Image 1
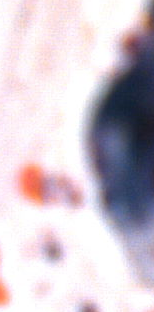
Digitized Pap smear, conventional preparation.
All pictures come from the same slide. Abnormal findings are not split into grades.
Read as not interpretable.
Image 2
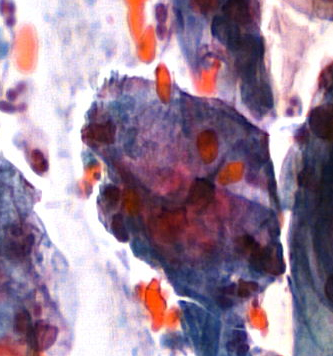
Classified as not interpretable.
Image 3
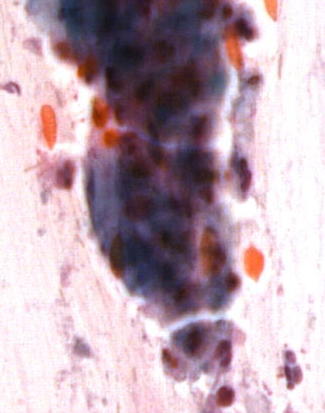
Seen here: not interpretable.